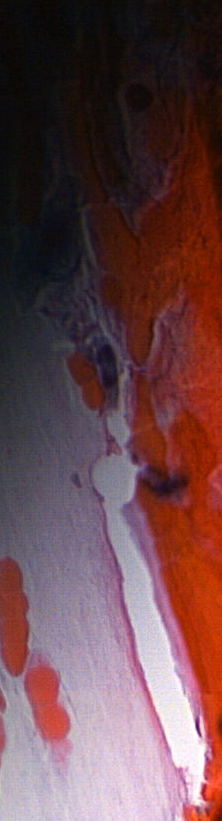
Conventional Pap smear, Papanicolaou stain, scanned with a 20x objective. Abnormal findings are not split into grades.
{"screening_result": "not interpretable"}